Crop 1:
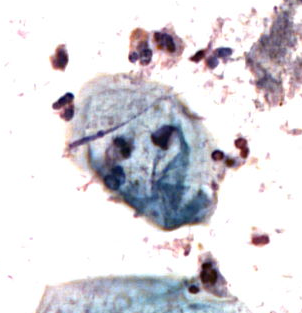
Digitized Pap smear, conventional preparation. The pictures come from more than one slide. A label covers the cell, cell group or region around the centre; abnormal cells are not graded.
Read as no epithelial abnormality (NILM).
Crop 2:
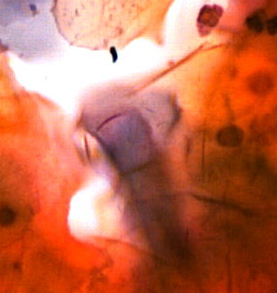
Classified as no epithelial abnormality (NILM).